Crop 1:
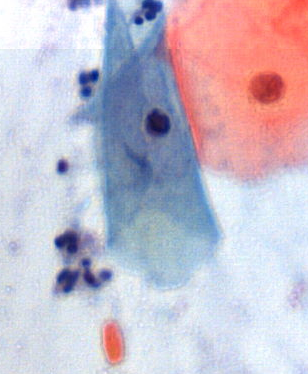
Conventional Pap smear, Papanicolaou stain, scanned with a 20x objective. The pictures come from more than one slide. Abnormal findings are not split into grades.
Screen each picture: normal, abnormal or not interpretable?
Interpretation: normal cells (NILM).
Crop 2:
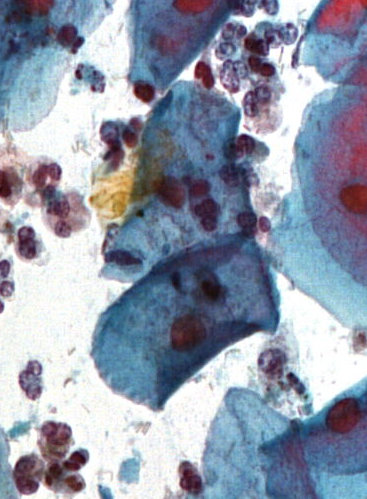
Seen here: normal cells (NILM).
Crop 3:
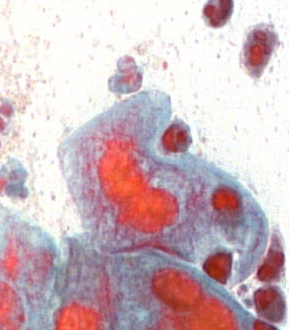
Seen here: abnormal epithelial cells.
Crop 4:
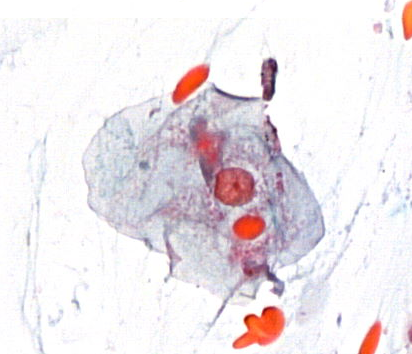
Classified as normal cells (NILM).
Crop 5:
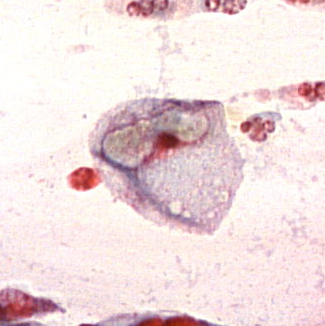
Read as normal cells (NILM).
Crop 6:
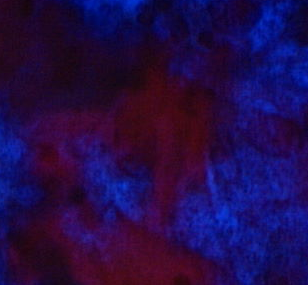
Read as not suitable for evaluation.
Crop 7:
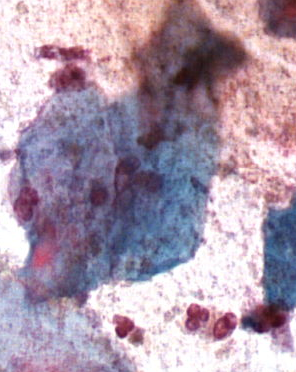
Read as normal cells (NILM).
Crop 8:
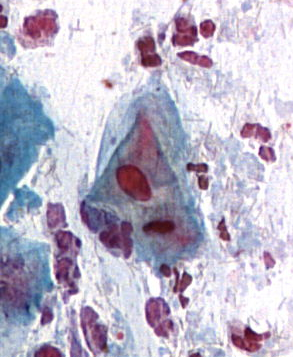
Normal cells (NILM).